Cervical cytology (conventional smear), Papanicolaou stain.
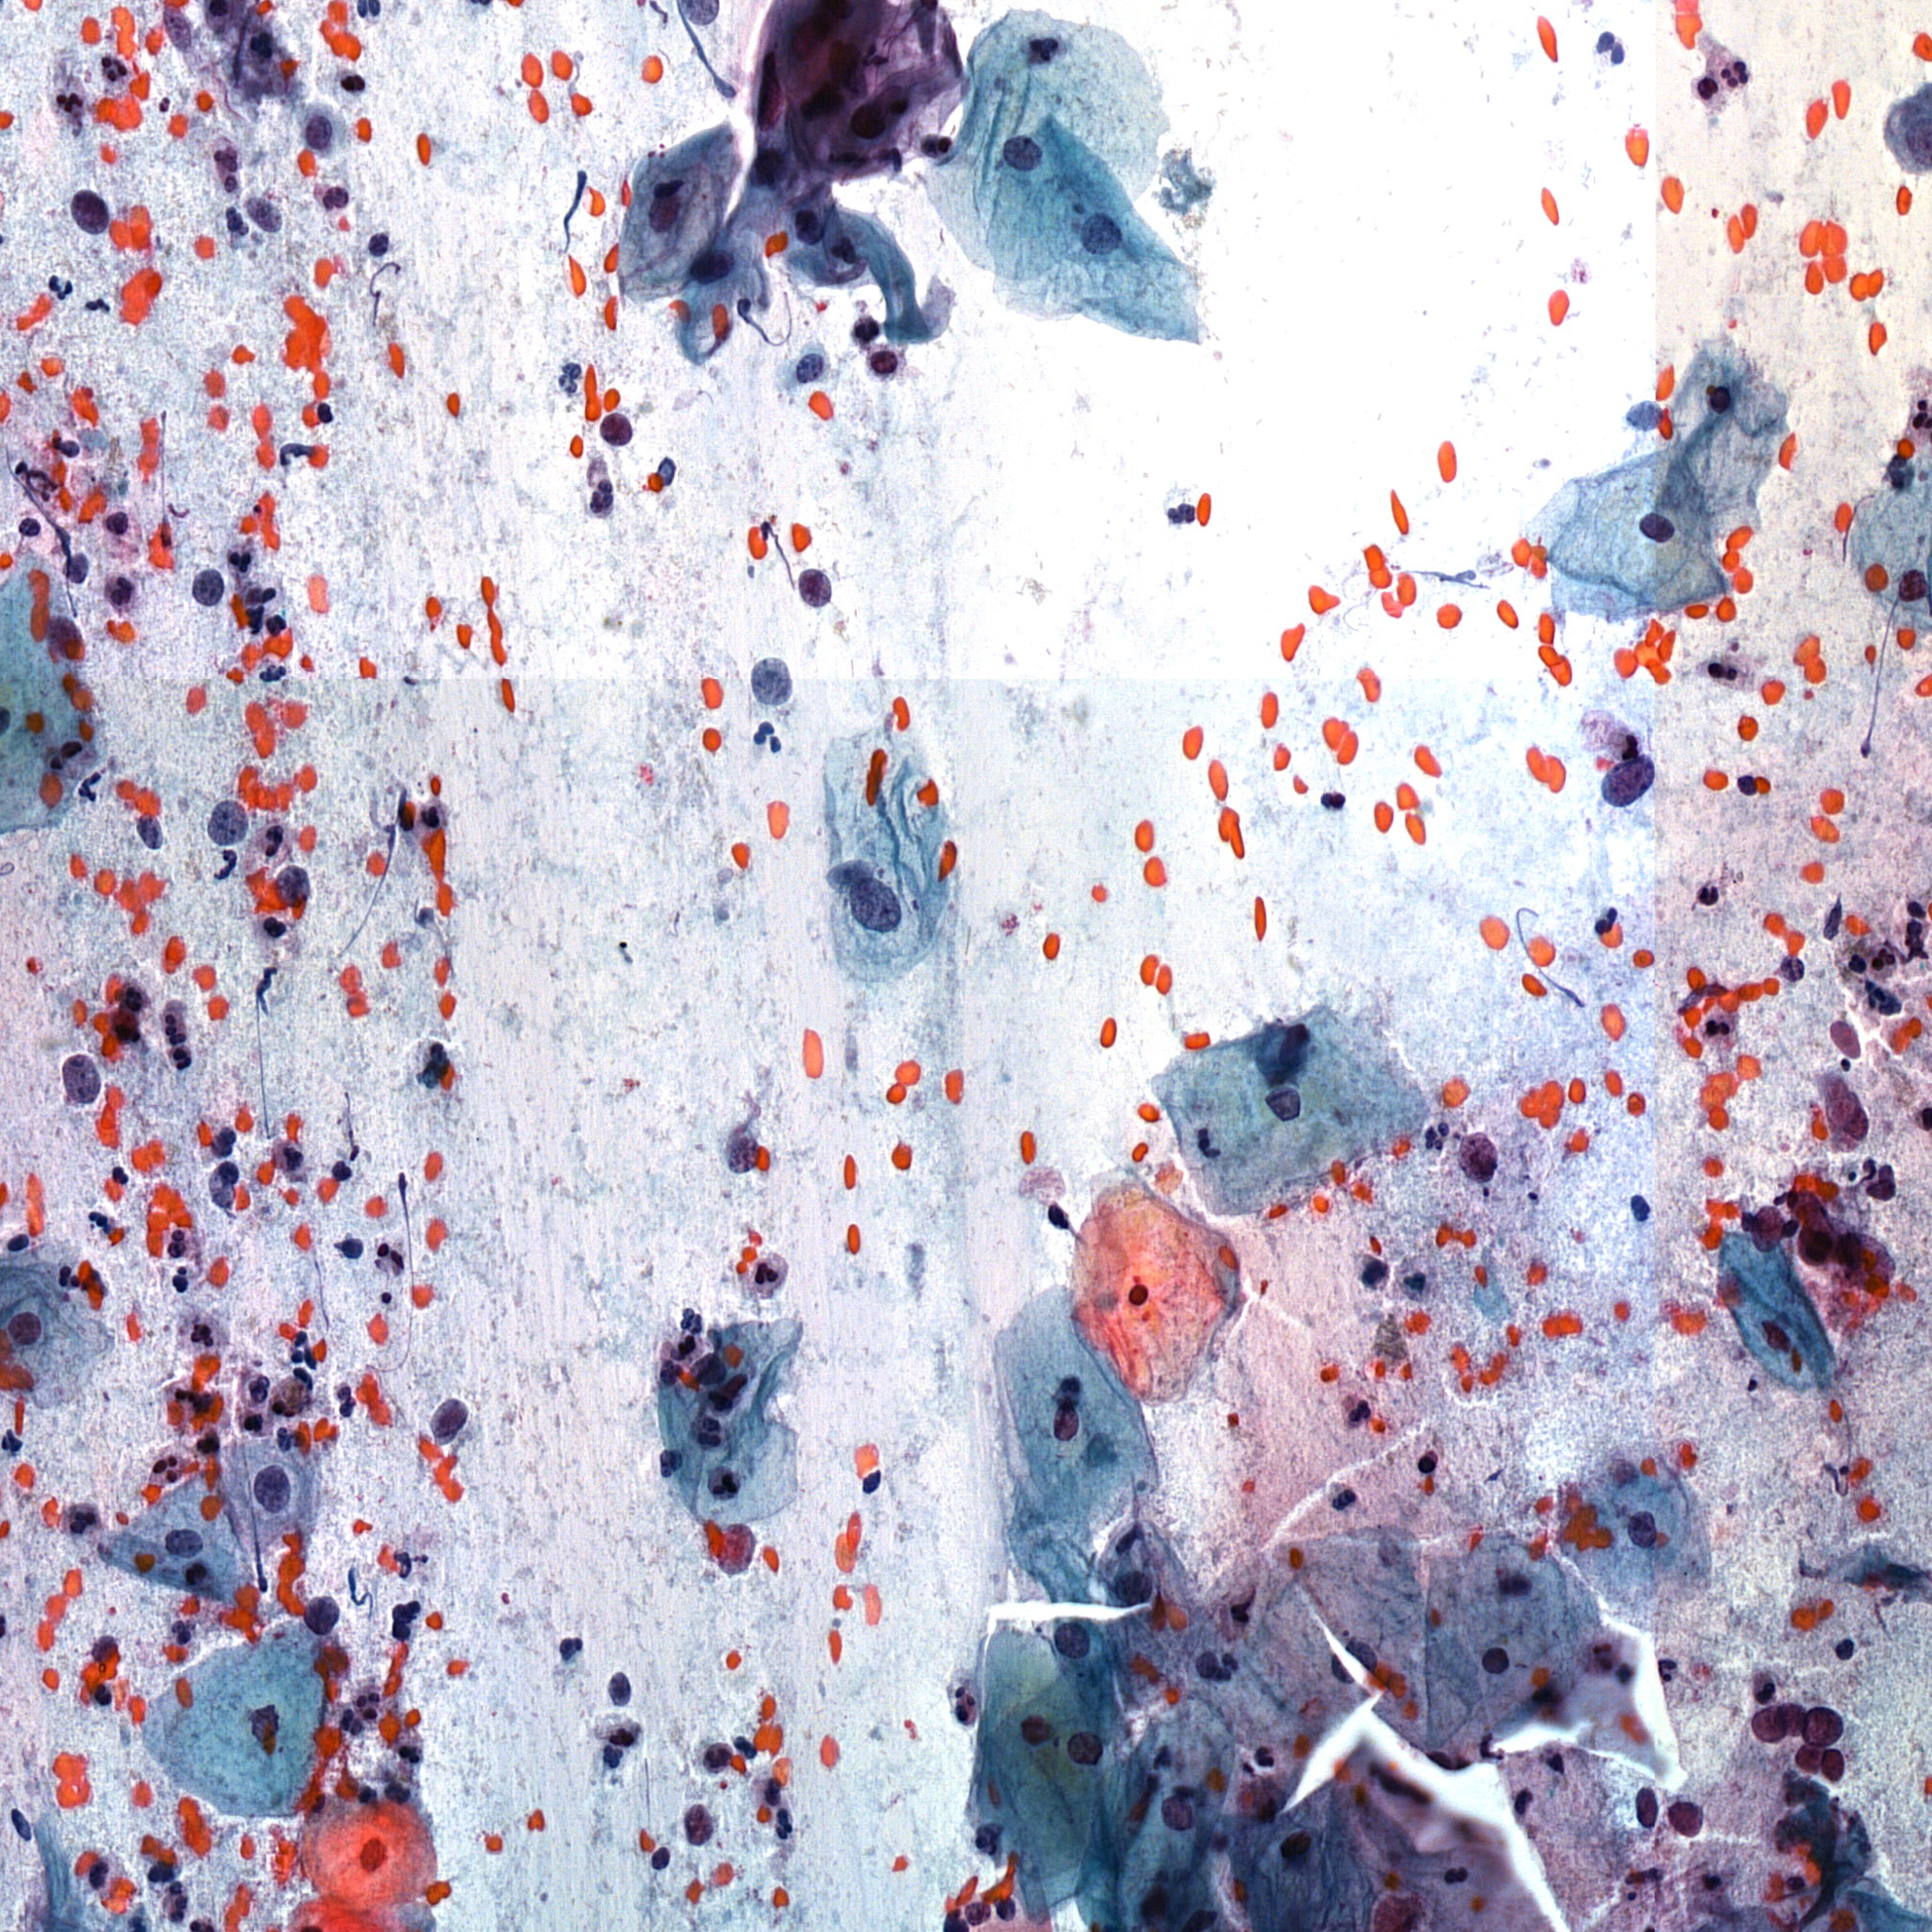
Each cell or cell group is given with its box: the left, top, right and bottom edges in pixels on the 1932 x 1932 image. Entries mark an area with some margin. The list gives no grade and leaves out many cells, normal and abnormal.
1. Normal cells (NILM): left=1764, top=367, right=1932, bottom=694
2. Normal cells (NILM): left=732, top=721, right=1048, bottom=1061
3. Normal cells (NILM): left=1065, top=922, right=1517, bottom=1302
4. Normal cells (NILM): left=1756, top=962, right=1932, bottom=1270
5. Normal cells (NILM): left=0, top=1141, right=203, bottom=1504